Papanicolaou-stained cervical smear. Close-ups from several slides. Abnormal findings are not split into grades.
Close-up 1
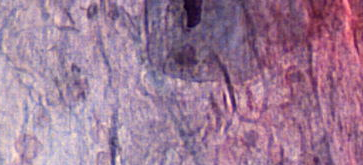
Interpretation: unsuitable for assessment.
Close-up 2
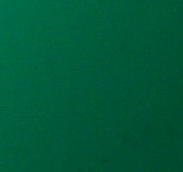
Seen here: unsuitable for assessment.
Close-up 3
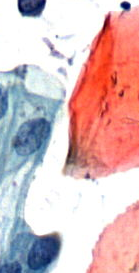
Abnormal epithelial cells.
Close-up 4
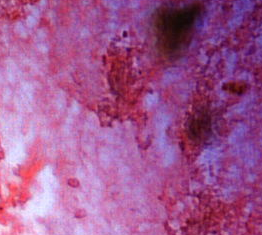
Classified as unsuitable for assessment.
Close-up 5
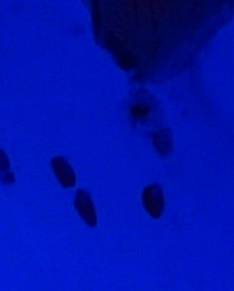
Seen here: unsuitable for assessment.